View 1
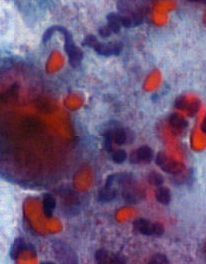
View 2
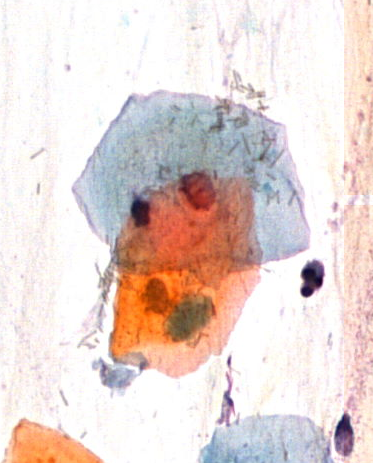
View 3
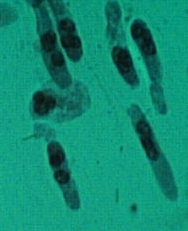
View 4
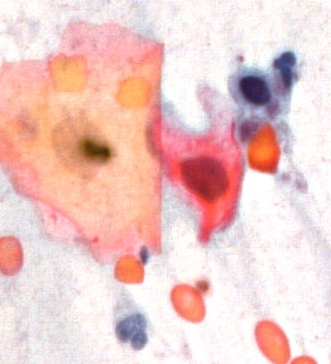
Papanicolaou-stained cervical smear.
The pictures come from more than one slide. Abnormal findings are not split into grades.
{"view_1": "not interpretable", "view_2": "normal cells (NILM)", "view_3": "normal cells (NILM)", "view_4": "abnormal cells (epithelial cell abnormality)"}